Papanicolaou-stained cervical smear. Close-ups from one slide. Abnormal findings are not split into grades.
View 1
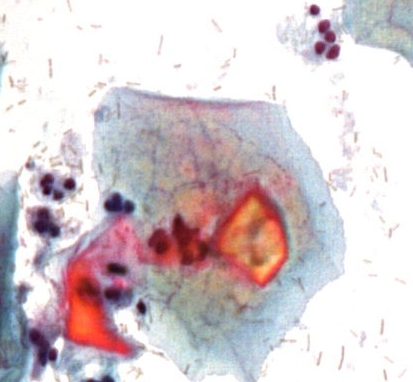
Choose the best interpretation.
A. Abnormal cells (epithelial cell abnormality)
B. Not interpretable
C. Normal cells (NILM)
B. Not interpretable
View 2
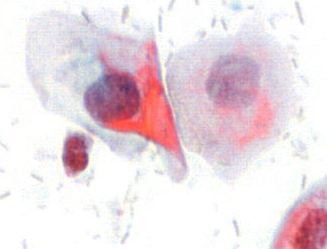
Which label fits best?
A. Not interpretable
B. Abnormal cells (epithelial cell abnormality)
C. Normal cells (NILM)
B. Abnormal cells (epithelial cell abnormality)
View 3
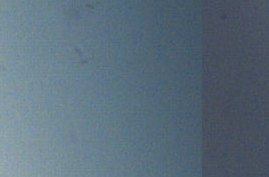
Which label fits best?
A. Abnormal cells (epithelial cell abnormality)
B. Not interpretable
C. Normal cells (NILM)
B. Not interpretable